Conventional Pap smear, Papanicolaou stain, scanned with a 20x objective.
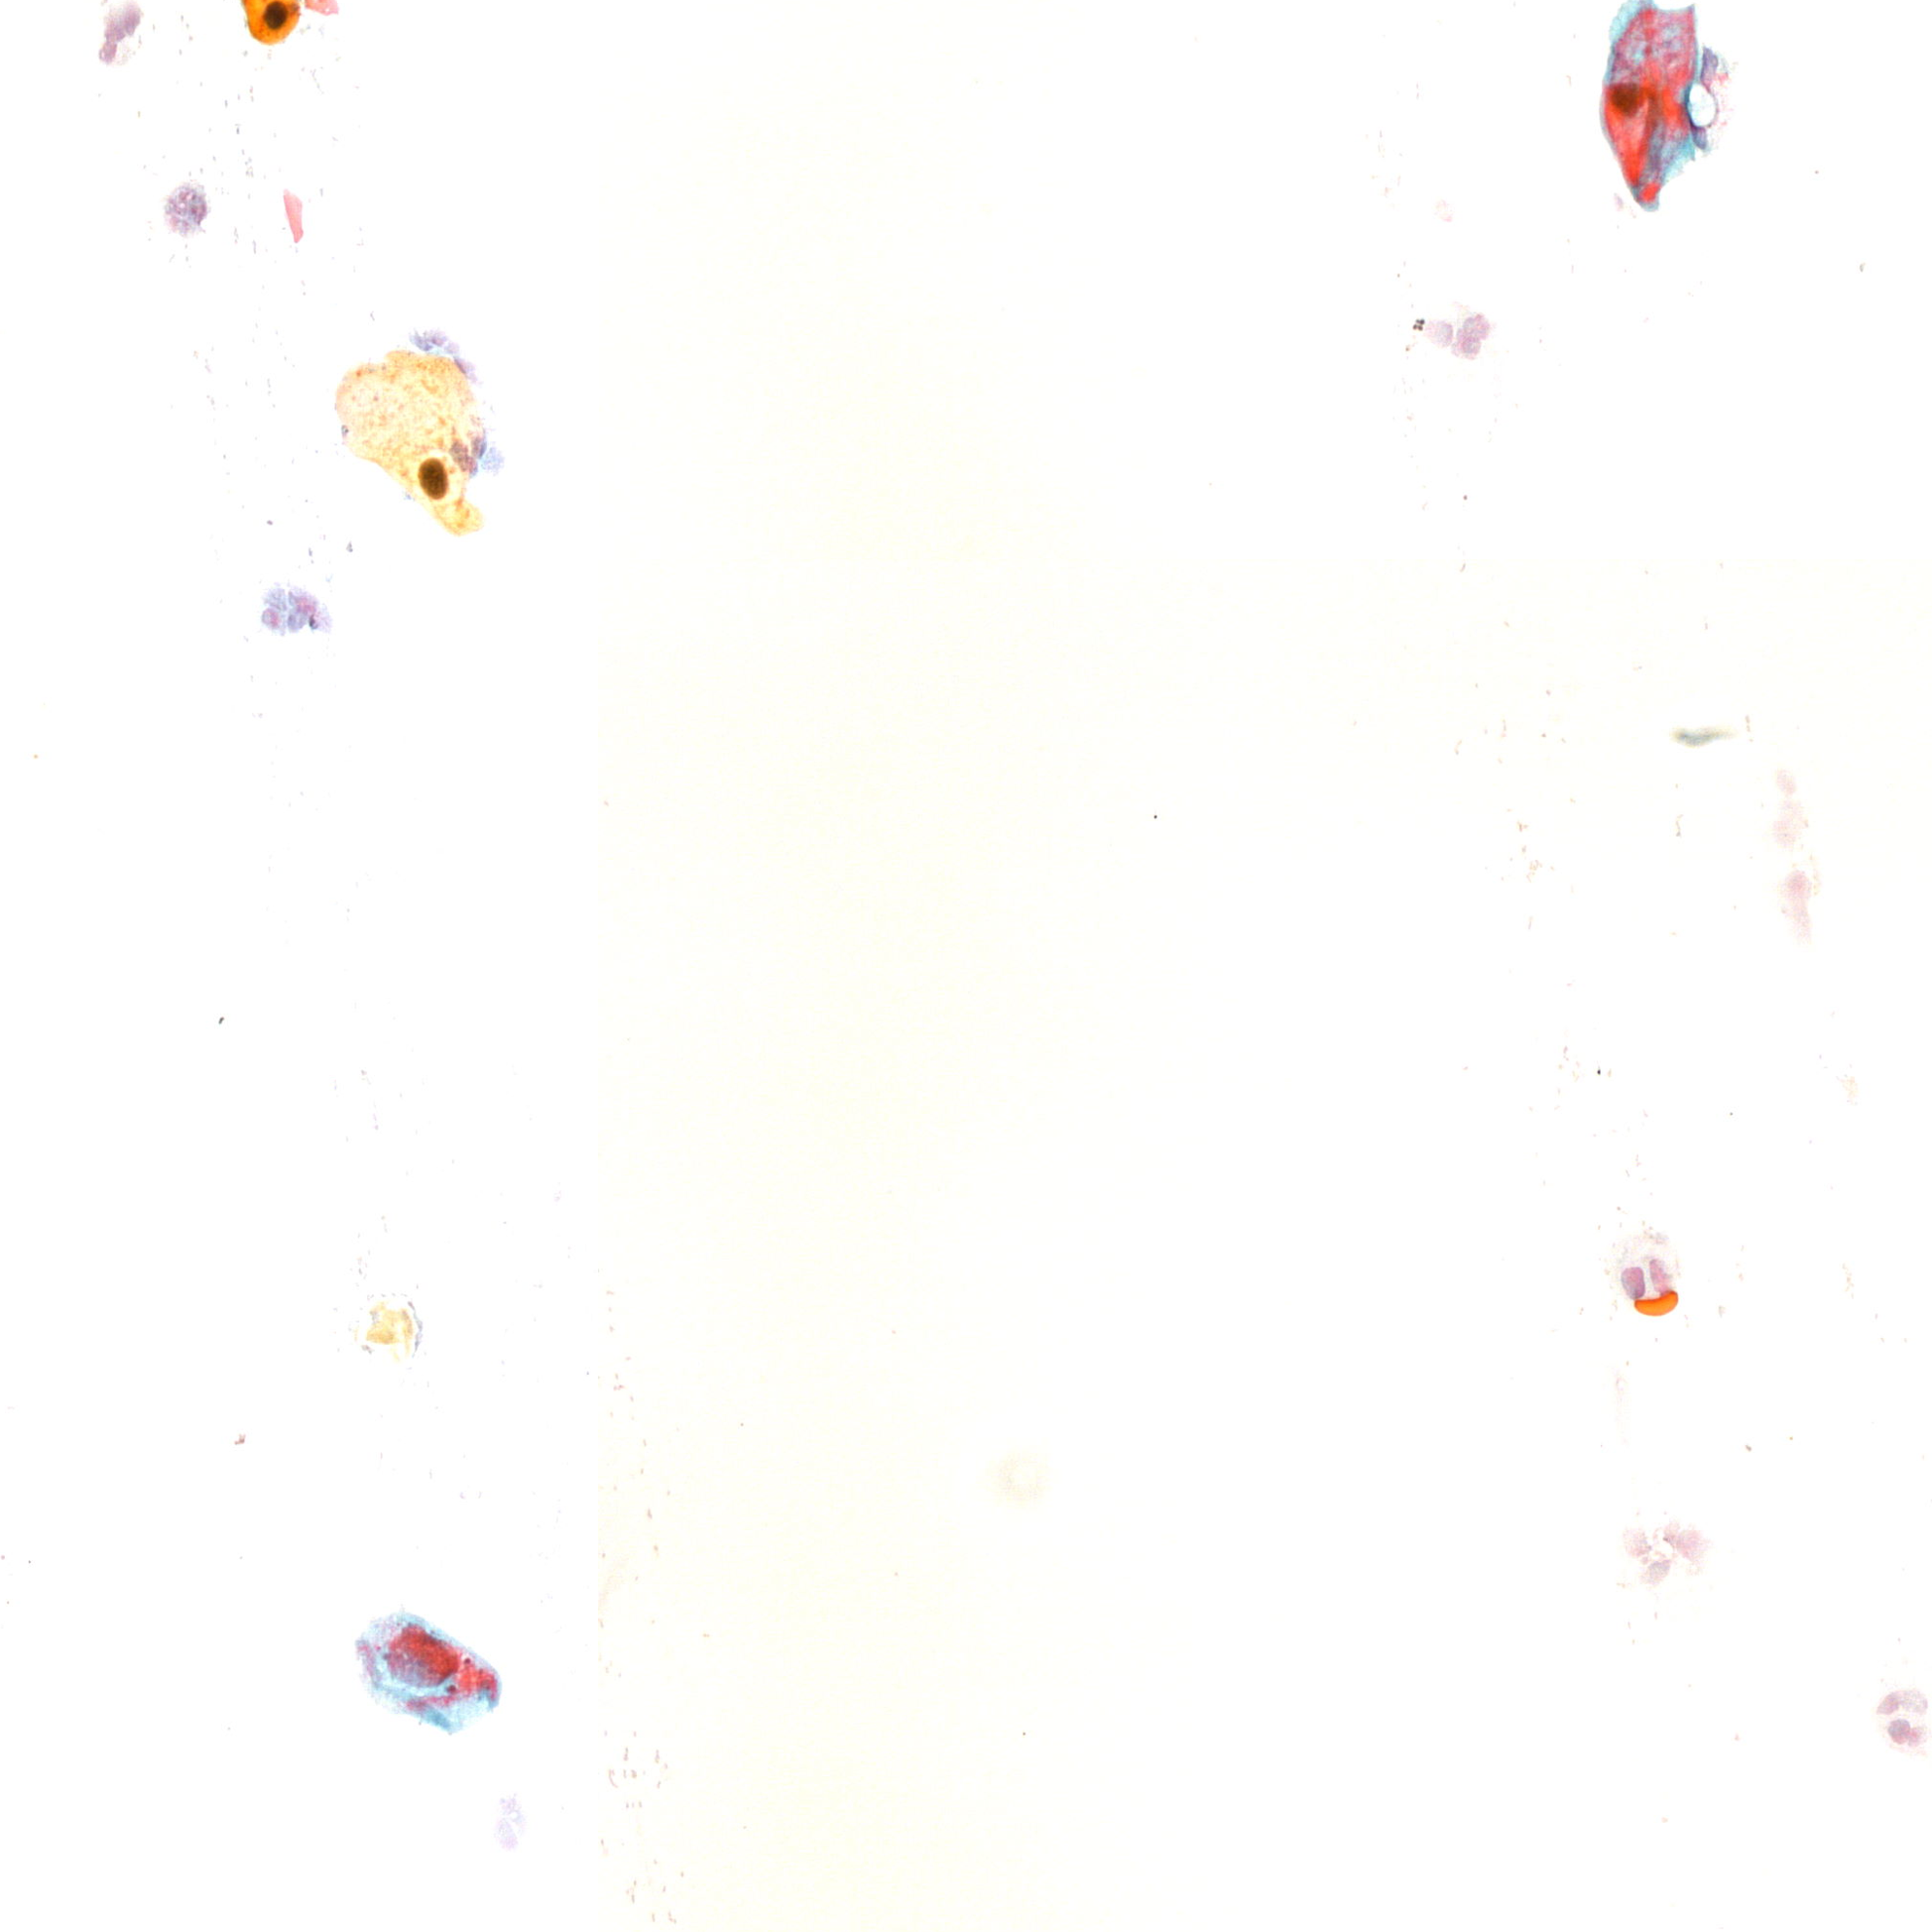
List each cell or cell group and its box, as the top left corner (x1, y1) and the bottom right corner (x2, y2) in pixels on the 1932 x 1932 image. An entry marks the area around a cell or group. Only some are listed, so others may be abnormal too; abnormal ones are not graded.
Abnormal cells (epithelial cell abnormality): x1=271, y1=1541, x2=508, y2=1775; x1=337, y1=1588, x2=580, y2=1815